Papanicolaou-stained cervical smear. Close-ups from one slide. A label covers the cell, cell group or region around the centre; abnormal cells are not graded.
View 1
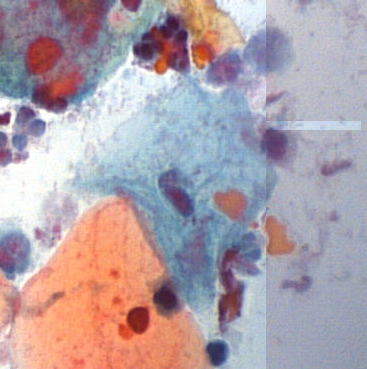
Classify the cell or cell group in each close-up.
Classified as normal cells (NILM).
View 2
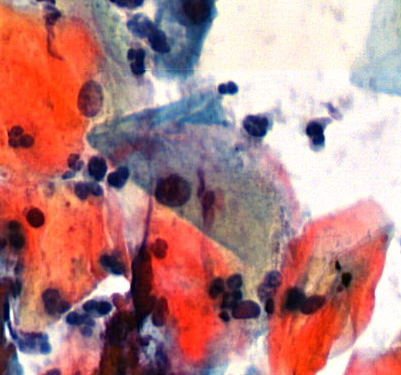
Seen here: normal cells (NILM).
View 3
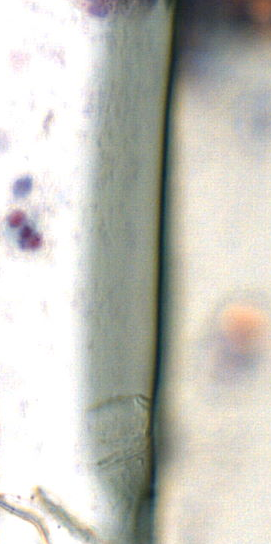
Seen here: unsuitable for assessment.
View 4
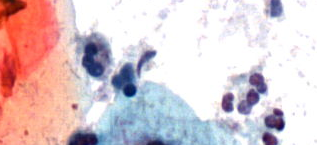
Interpretation: unsuitable for assessment.
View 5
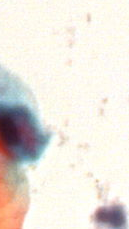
Classified as unsuitable for assessment.
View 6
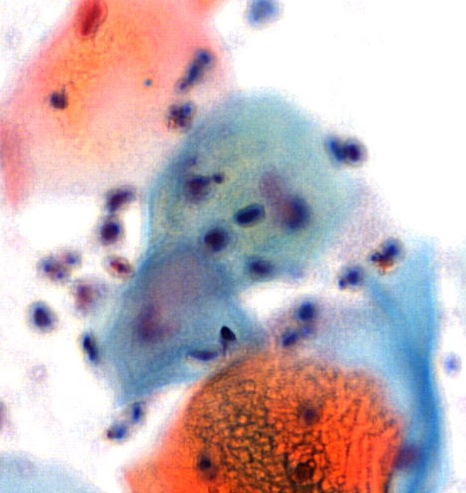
Unsuitable for assessment.